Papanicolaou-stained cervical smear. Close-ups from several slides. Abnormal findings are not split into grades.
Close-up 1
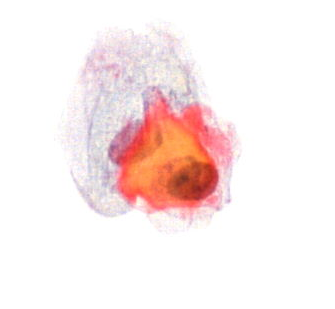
Classified as abnormal cells (epithelial cell abnormality).
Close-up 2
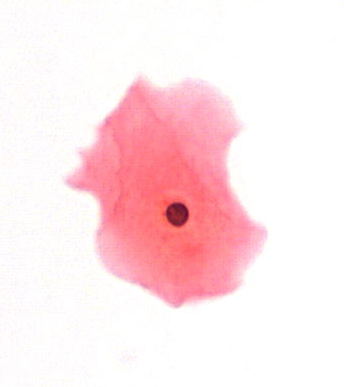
Normal cells (NILM).
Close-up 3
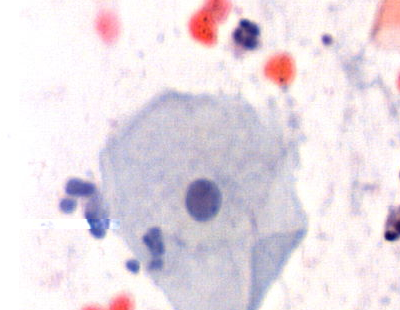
Classified as normal cells (NILM).
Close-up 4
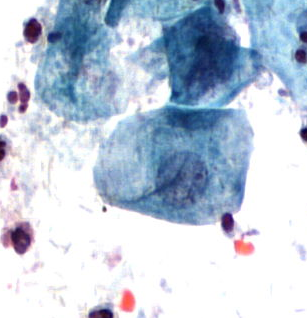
Abnormal cells (epithelial cell abnormality).
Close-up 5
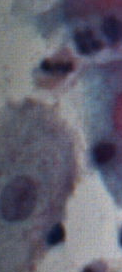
Interpretation: not suitable for evaluation.
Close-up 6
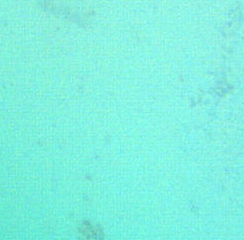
Classified as not suitable for evaluation.